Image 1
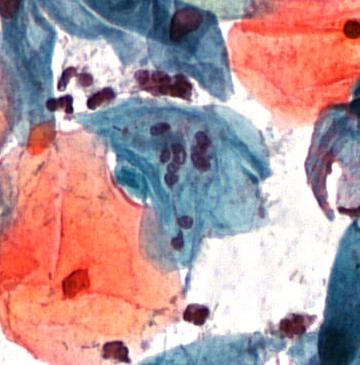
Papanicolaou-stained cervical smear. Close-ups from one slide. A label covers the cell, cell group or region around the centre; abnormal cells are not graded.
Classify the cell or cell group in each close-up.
Normal cells (NILM).
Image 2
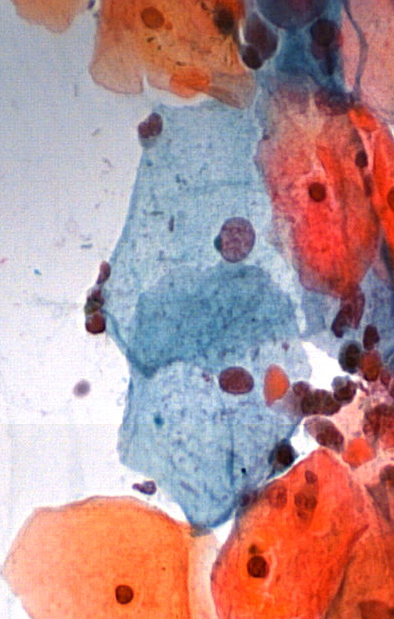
Classified as normal cells (NILM).
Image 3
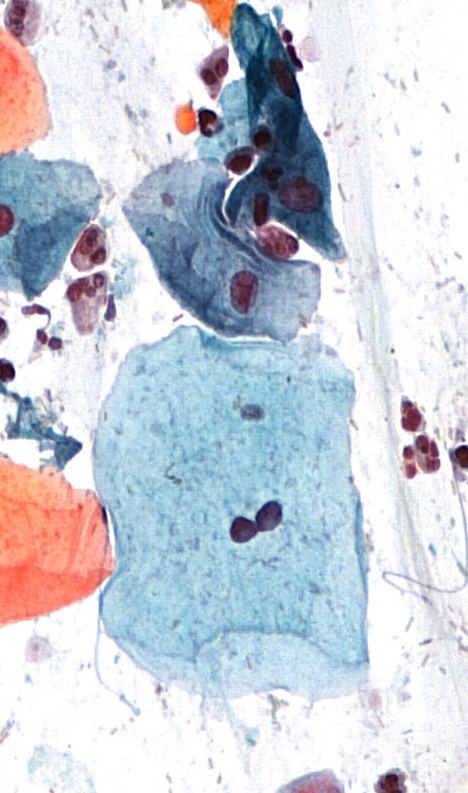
Seen here: normal cells (NILM).
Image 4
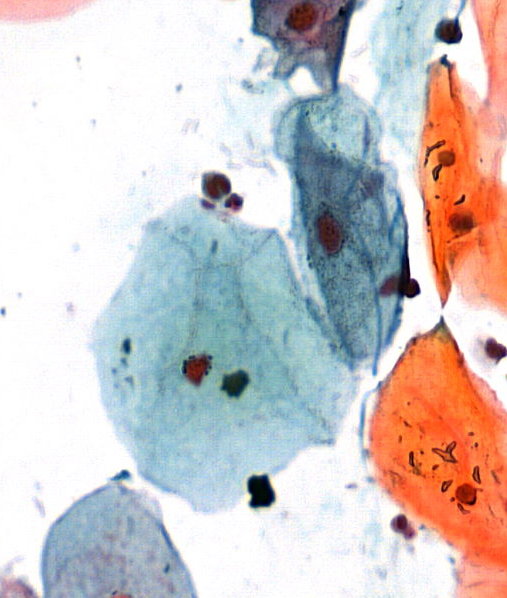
Interpretation: normal cells (NILM).
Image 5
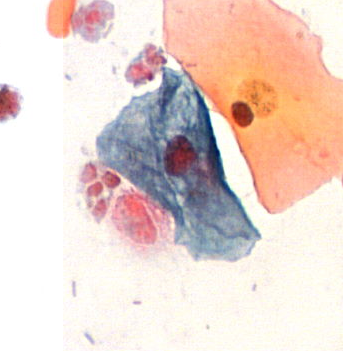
Normal cells (NILM).
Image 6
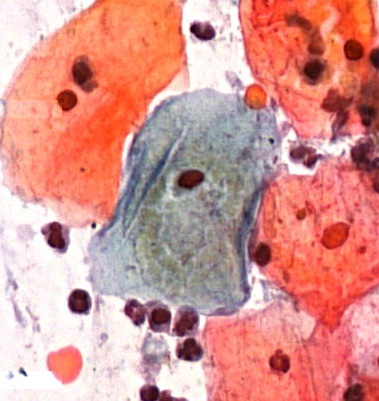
Seen here: normal cells (NILM).